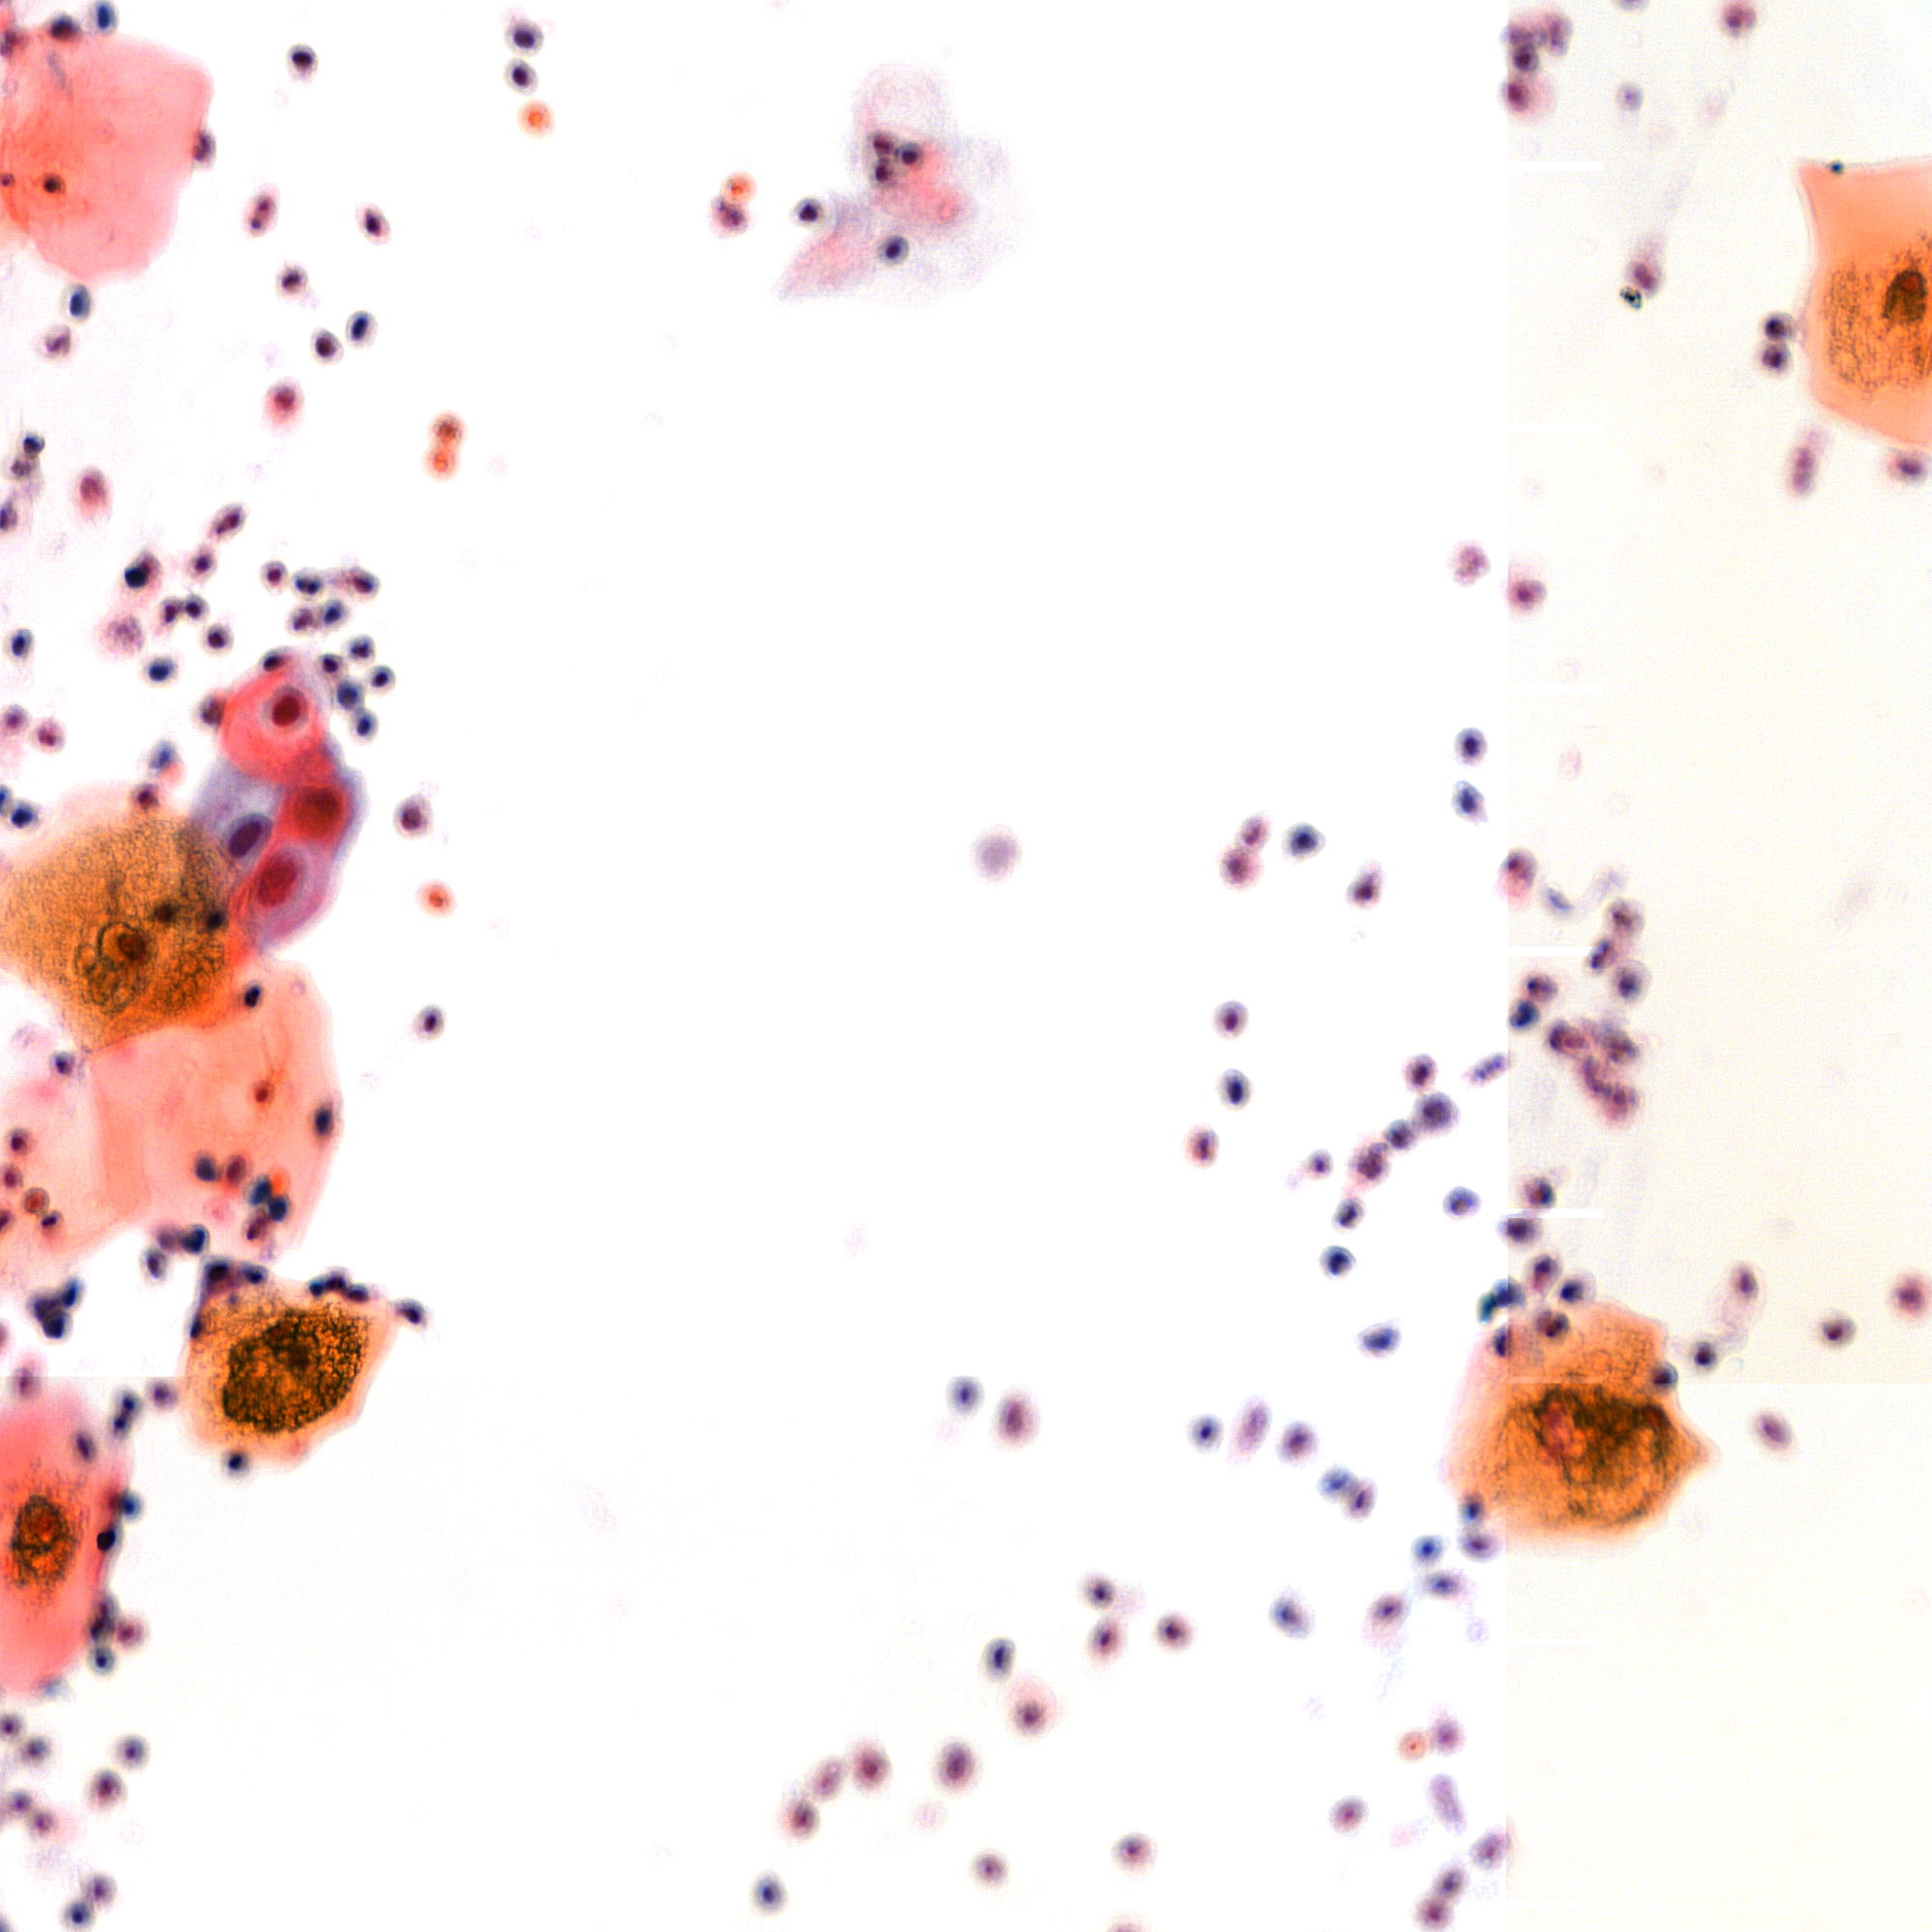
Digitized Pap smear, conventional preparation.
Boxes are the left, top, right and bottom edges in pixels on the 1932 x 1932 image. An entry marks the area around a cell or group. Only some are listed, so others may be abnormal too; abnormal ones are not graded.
1. Normal, NILM: left=0, top=0, right=269, bottom=383
2. Abnormal cells (epithelial cell abnormality): left=129, top=570, right=452, bottom=939